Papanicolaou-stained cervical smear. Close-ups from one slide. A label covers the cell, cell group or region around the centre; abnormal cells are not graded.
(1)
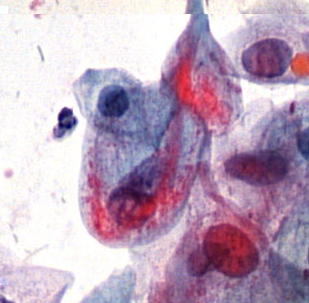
Interpretation: epithelial cell abnormality.
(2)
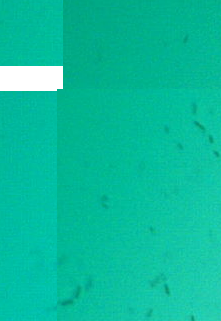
Classified as not suitable for evaluation.
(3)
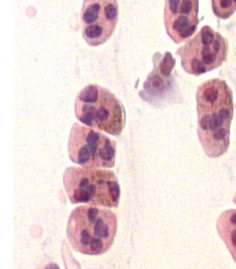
Interpretation: not suitable for evaluation.